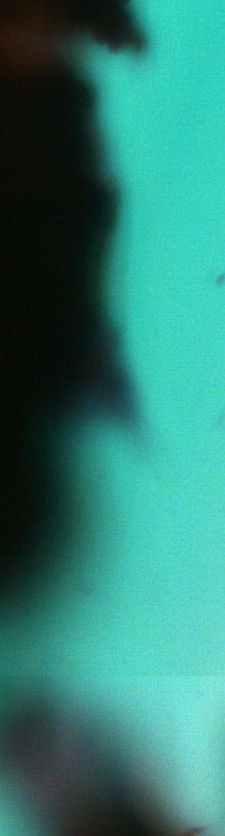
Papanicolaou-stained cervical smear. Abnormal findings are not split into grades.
{"screening_result": "not interpretable"}